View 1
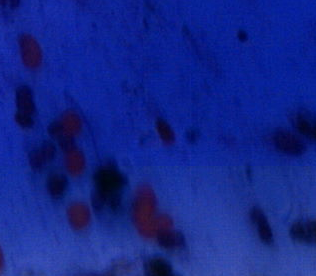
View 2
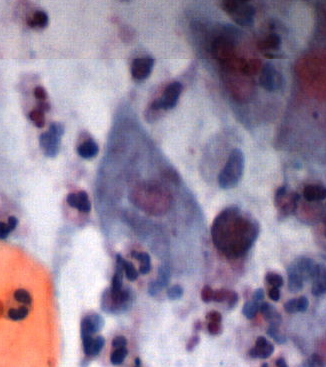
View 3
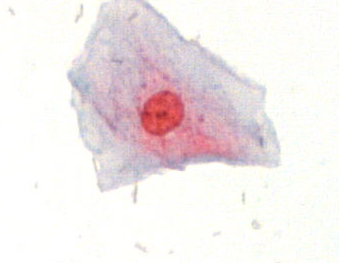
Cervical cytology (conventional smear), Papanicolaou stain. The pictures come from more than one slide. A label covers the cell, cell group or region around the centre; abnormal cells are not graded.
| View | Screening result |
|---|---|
| 1 | unsuitable for assessment |
| 2 | unsuitable for assessment |
| 3 | negative for intraepithelial lesion or malignancy (NILM) |